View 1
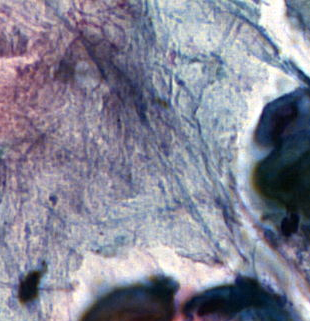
Digitized Pap smear, conventional preparation.
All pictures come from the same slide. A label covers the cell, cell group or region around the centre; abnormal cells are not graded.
Read as not interpretable.
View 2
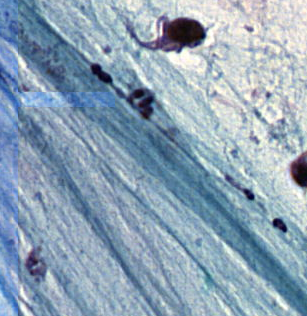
Seen here: not interpretable.
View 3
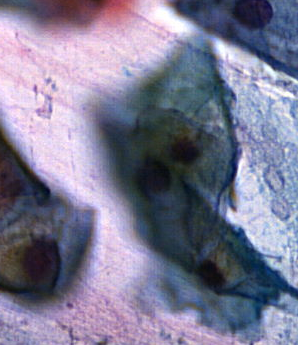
Seen here: not interpretable.
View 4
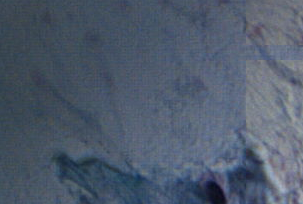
Interpretation: not interpretable.
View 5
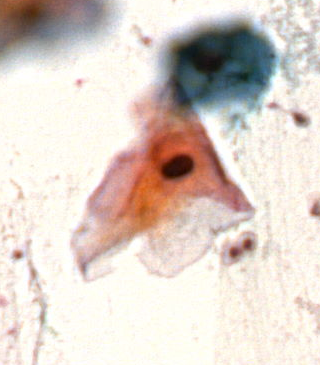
Interpretation: not interpretable.
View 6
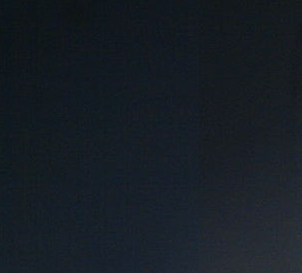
Classified as not interpretable.
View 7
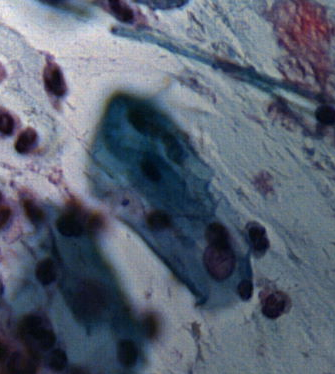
Seen here: not interpretable.
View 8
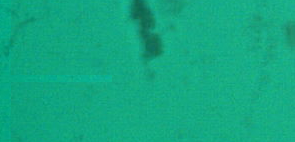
Read as not interpretable.